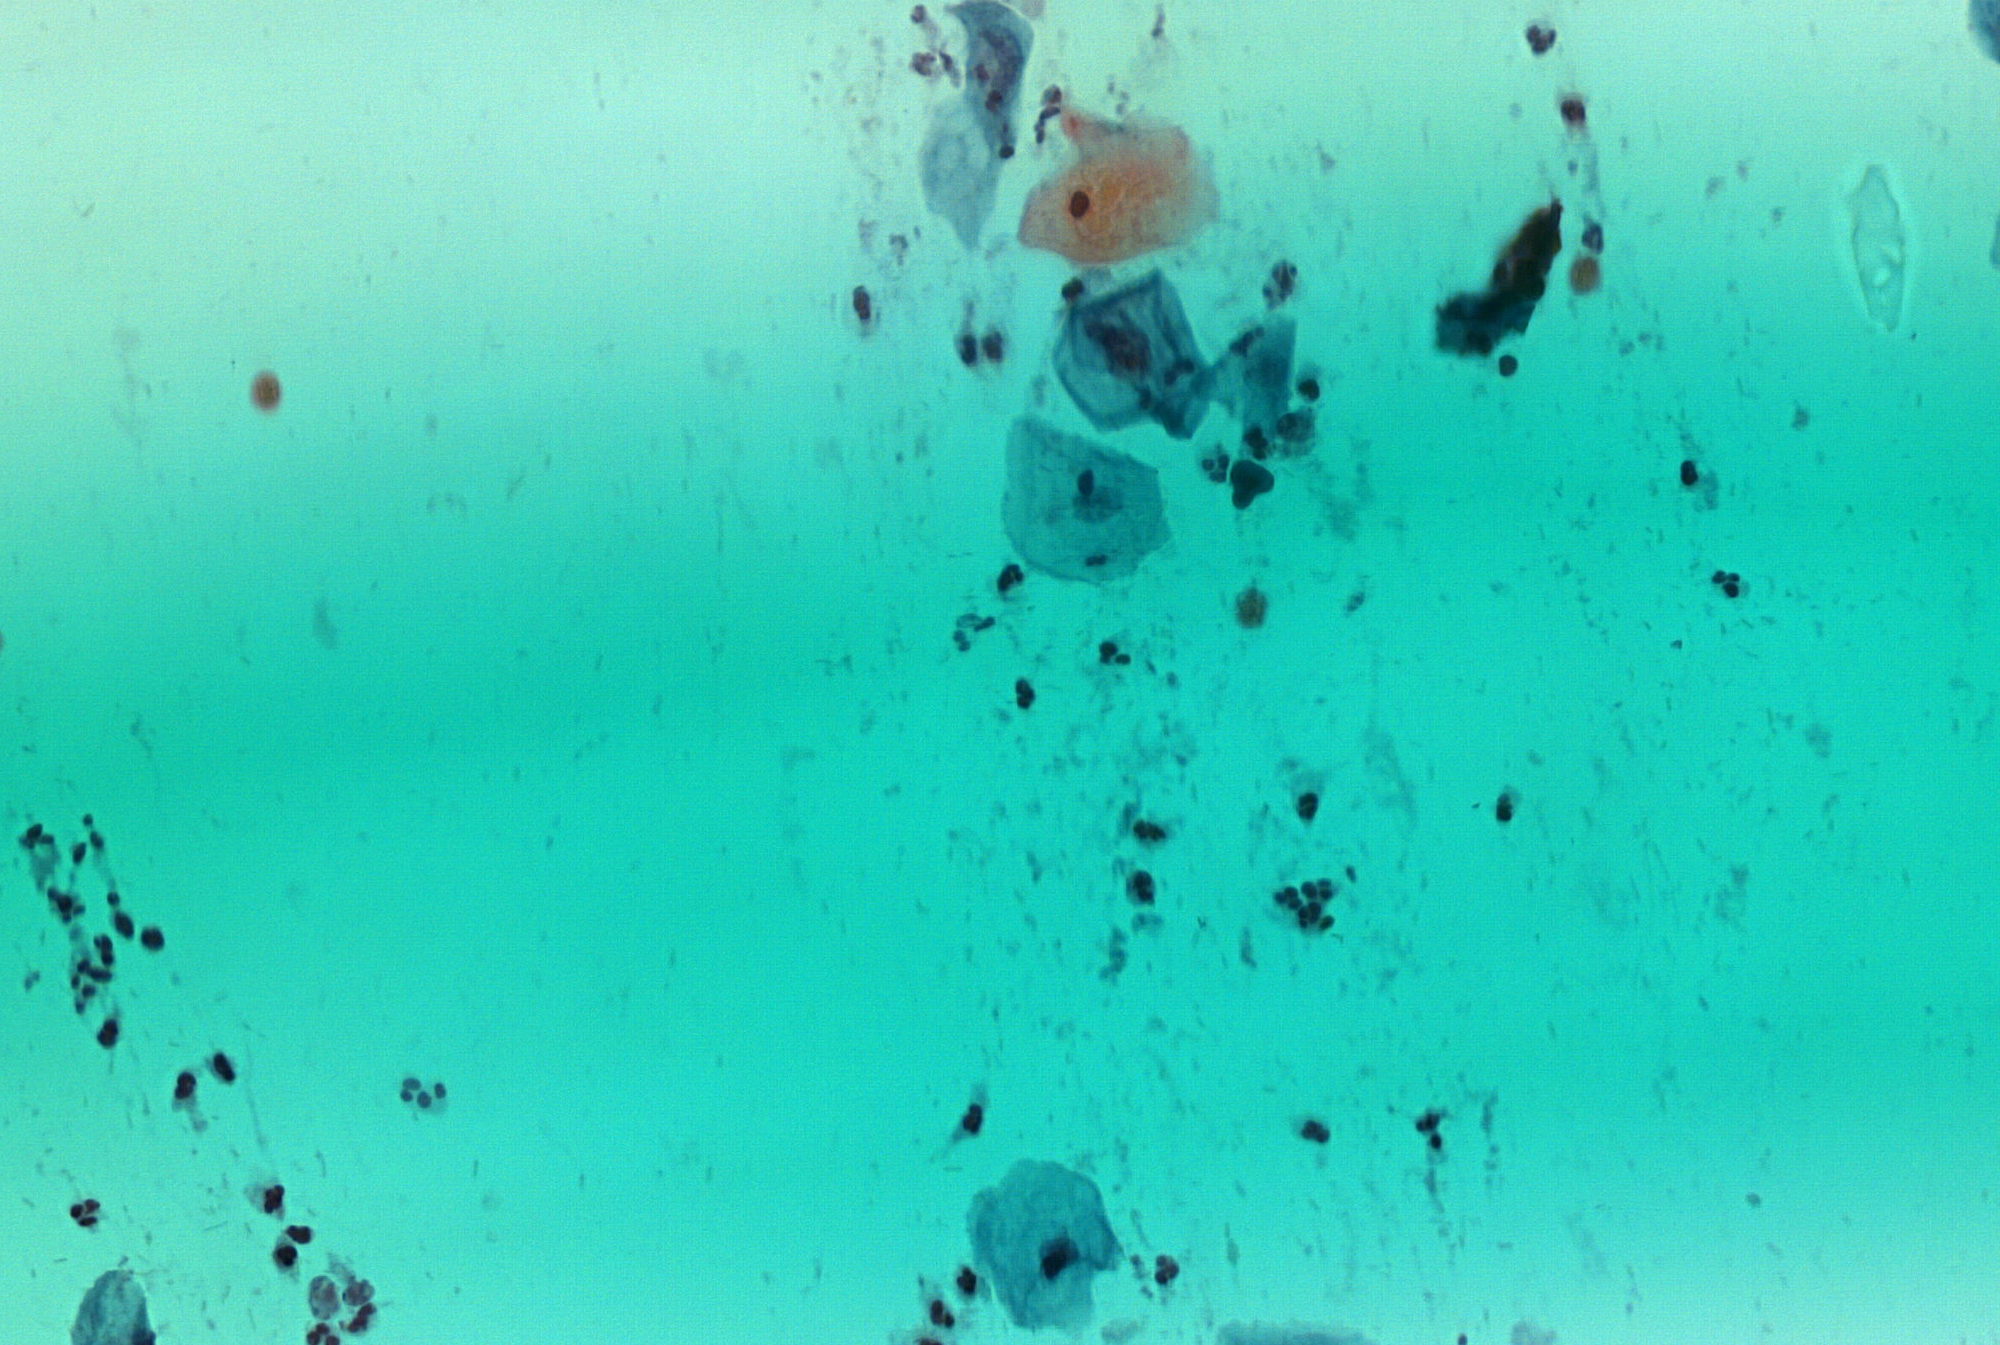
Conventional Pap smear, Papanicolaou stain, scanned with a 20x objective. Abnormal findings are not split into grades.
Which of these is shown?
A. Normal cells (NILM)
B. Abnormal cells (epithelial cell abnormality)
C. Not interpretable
C. Not interpretable